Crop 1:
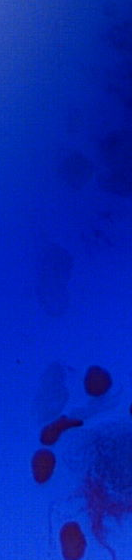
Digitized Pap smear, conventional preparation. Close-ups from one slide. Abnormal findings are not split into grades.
Seen here: not suitable for evaluation.
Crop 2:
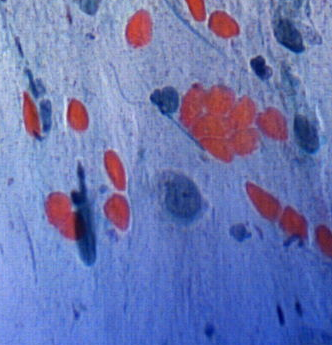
Classified as not suitable for evaluation.
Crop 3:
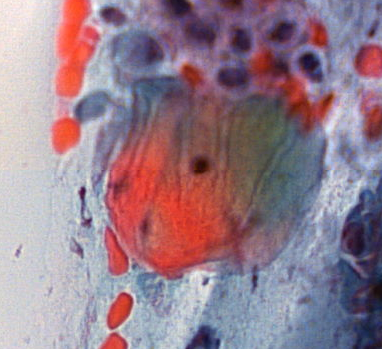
Read as no epithelial abnormality (NILM).
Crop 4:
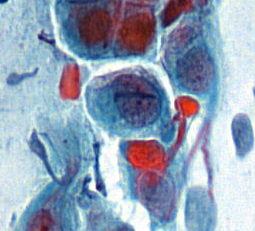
Classified as no epithelial abnormality (NILM).
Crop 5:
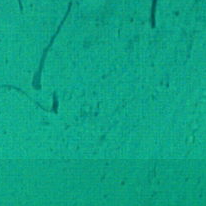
Read as not suitable for evaluation.
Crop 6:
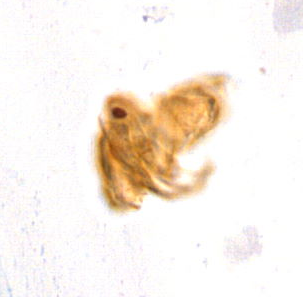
Seen here: not suitable for evaluation.